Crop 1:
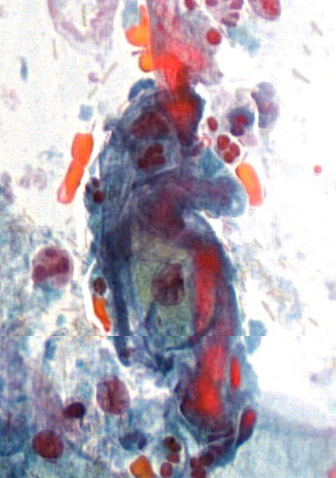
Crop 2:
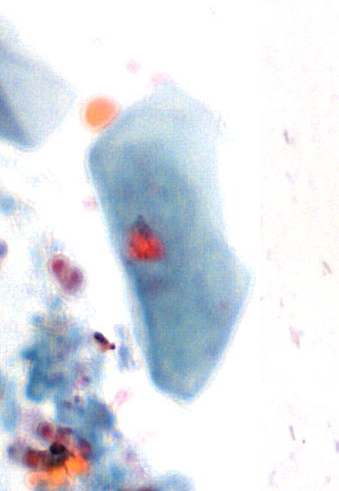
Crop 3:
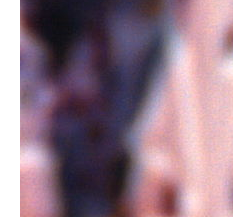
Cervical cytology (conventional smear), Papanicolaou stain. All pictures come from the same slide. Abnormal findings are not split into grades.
Crop 1: not suitable for evaluation
Crop 2: not suitable for evaluation
Crop 3: not suitable for evaluation